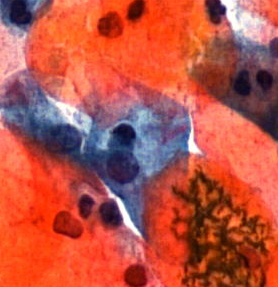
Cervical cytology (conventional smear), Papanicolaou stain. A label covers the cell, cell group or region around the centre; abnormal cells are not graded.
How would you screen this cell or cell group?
Negative for intraepithelial lesion or malignancy (NILM).